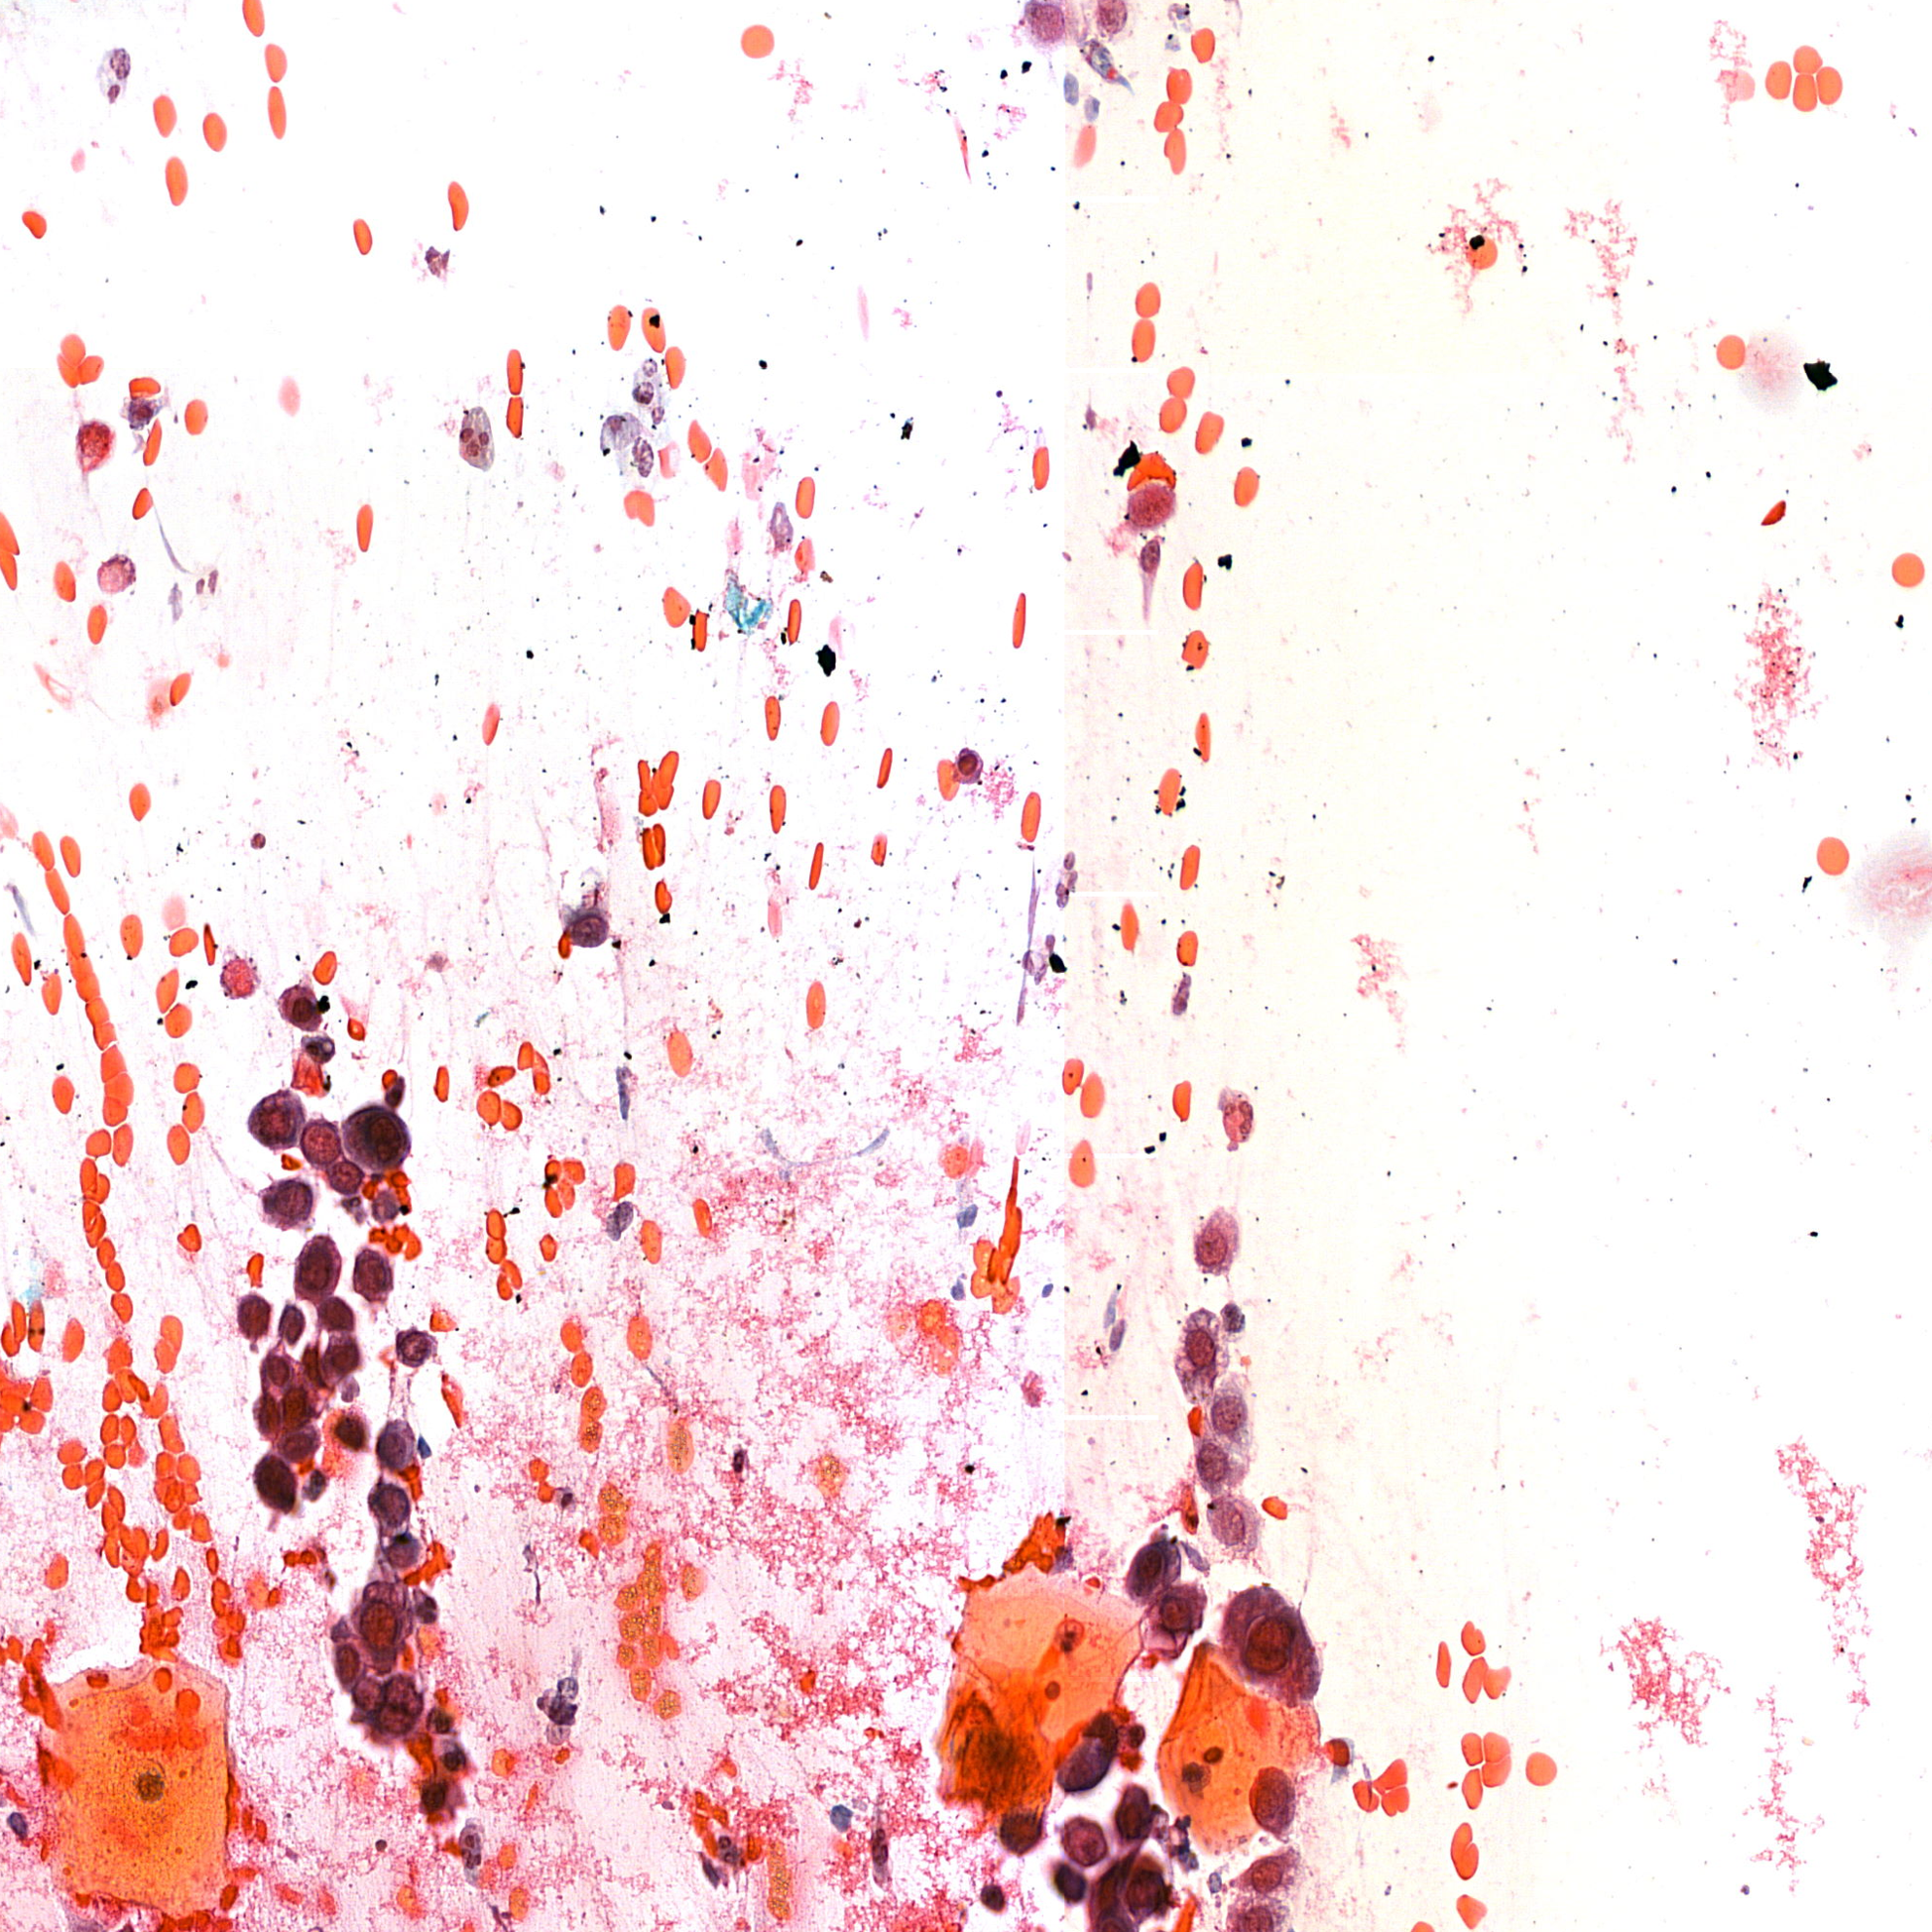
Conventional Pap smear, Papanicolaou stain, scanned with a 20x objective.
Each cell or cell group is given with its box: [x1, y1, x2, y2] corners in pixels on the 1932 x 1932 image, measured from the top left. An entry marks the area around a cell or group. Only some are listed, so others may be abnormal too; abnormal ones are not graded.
- [0, 408, 126, 688]: not interpretable
- [1073, 1210, 1354, 1546]: normal cells (NILM)
- [0, 1240, 137, 1559]: not interpretable
- [847, 1478, 1219, 1932]: normal cells (NILM)
- [1060, 1525, 1427, 1932]: epithelial cell abnormality
- [0, 1558, 380, 1932]: normal cells (NILM)